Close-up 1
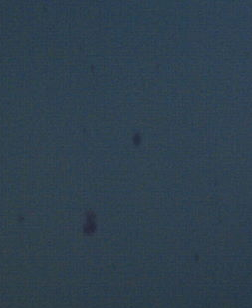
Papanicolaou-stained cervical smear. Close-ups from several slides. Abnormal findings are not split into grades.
Screening result: not interpretable
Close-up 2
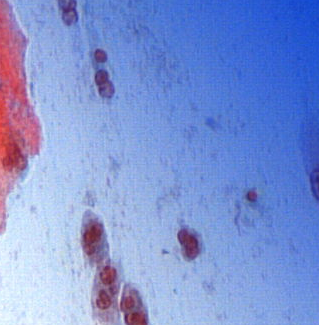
Screening result: not interpretable
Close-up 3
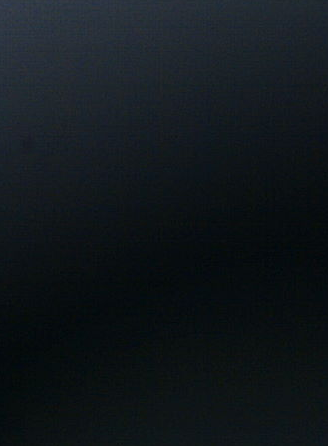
Screening result: not interpretable
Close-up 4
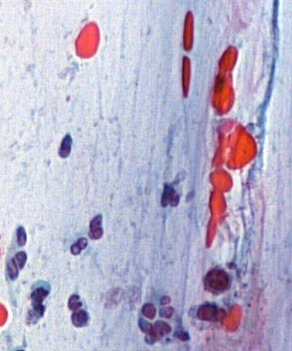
Screening result: not interpretable
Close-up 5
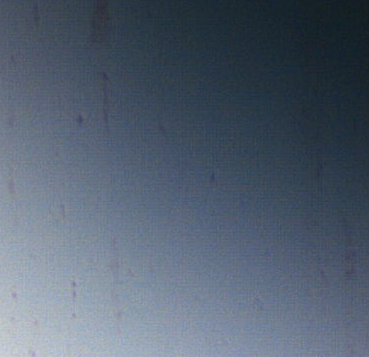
Screening result: not interpretable